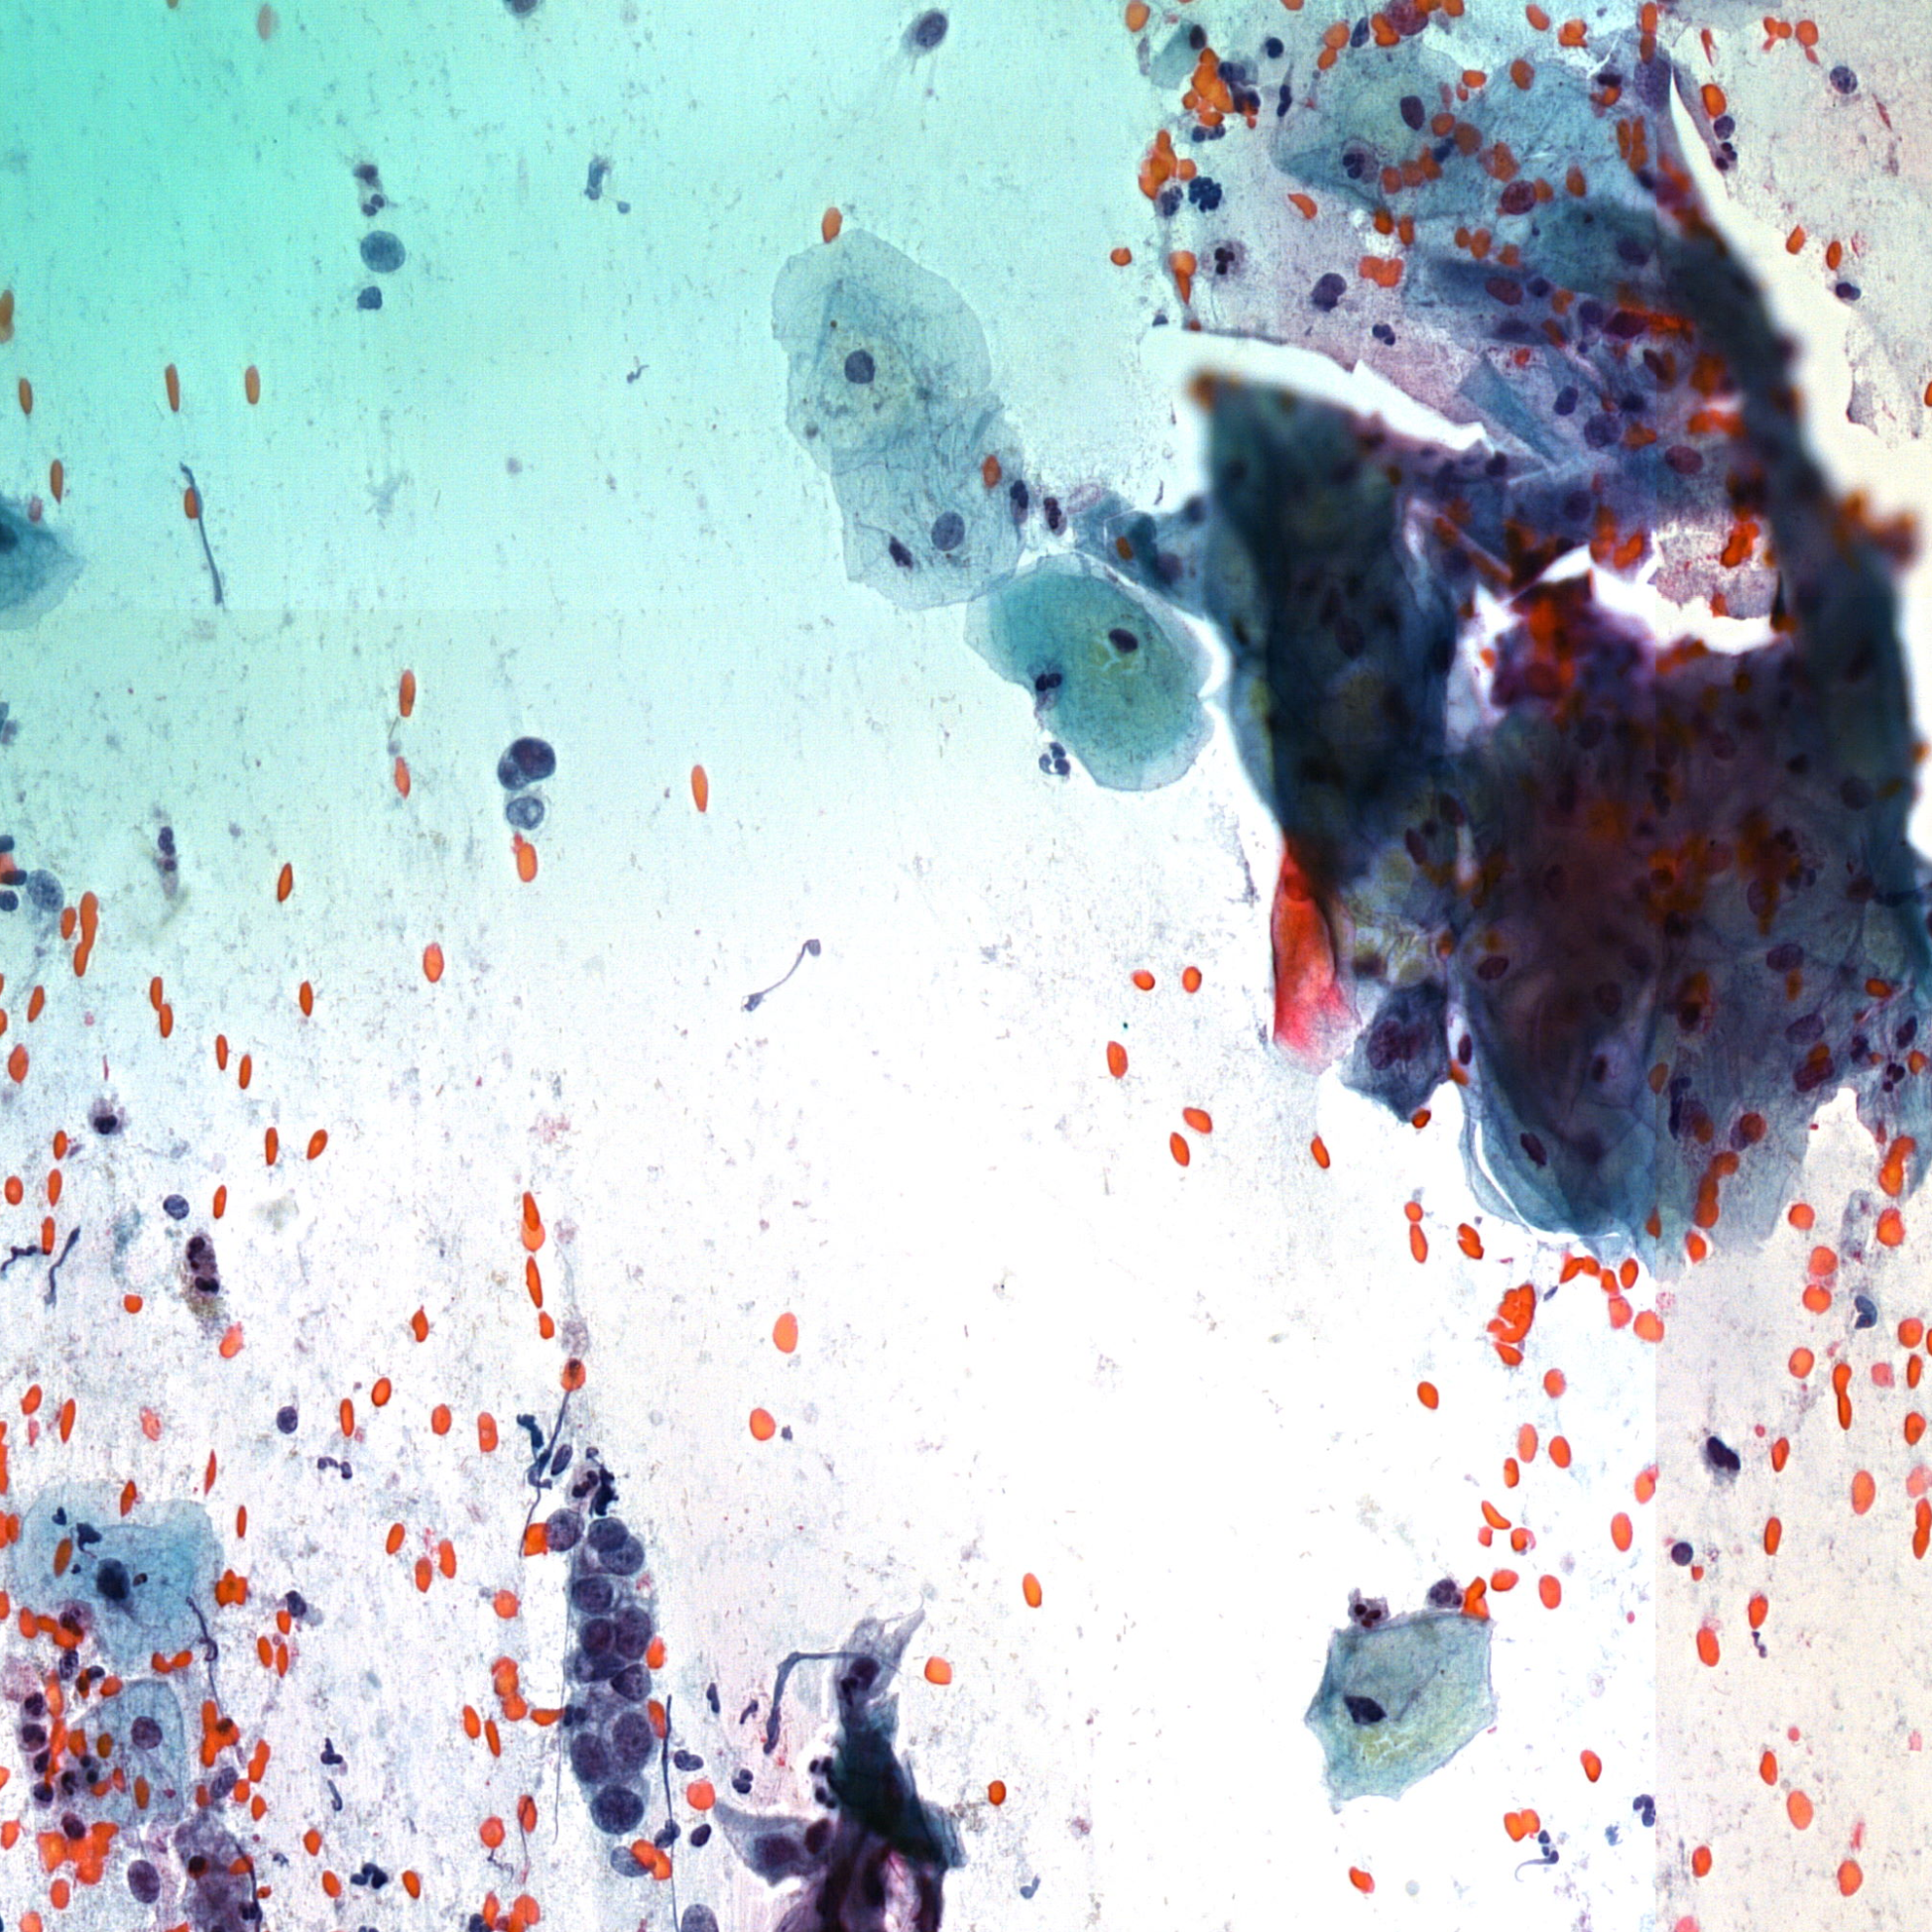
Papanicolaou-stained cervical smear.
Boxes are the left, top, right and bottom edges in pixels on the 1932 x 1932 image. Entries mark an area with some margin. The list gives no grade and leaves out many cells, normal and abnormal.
- left=884, top=465, right=1291, bottom=883: no epithelial abnormality (NILM)
- left=1245, top=921, right=1528, bottom=1200: abnormal epithelial cells